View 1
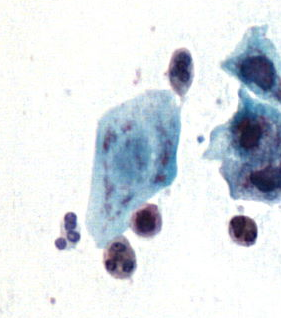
Digitized Pap smear, conventional preparation.
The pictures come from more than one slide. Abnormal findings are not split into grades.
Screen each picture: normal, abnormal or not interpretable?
Interpretation: abnormal epithelial cells.
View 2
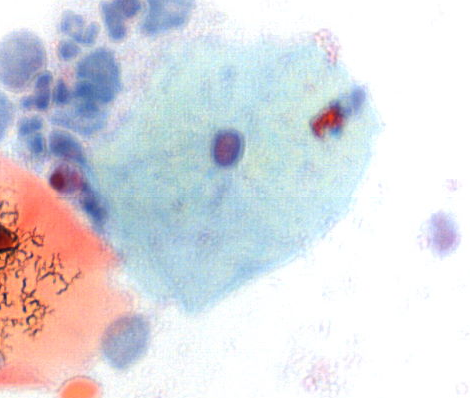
Interpretation: not suitable for evaluation.
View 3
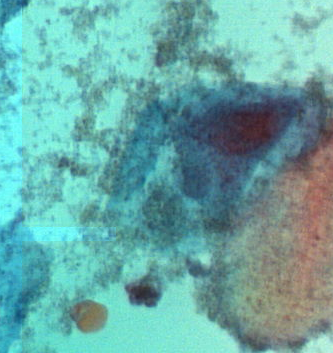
Seen here: not suitable for evaluation.